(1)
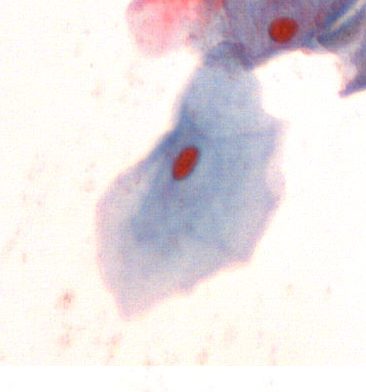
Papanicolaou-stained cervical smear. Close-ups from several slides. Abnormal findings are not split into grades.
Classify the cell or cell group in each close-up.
Negative for intraepithelial lesion or malignancy (NILM).
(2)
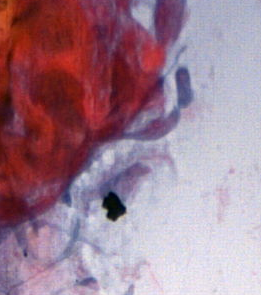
Read as epithelial cell abnormality.
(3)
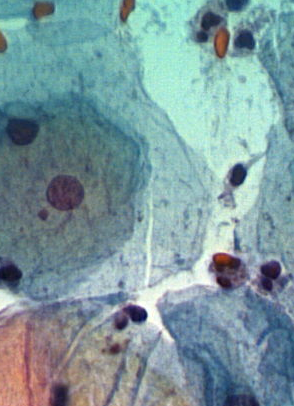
Read as negative for intraepithelial lesion or malignancy (NILM).
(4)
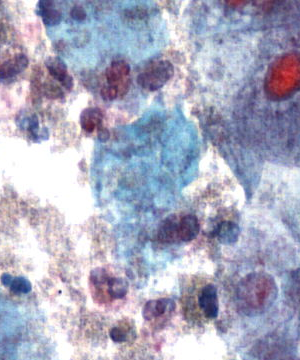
Classified as negative for intraepithelial lesion or malignancy (NILM).